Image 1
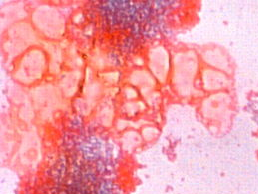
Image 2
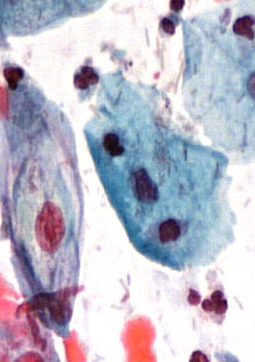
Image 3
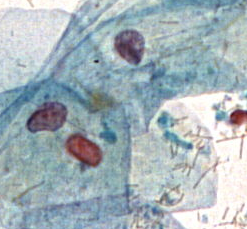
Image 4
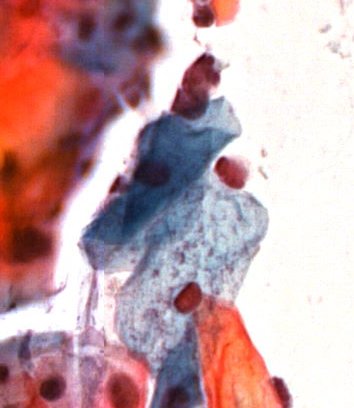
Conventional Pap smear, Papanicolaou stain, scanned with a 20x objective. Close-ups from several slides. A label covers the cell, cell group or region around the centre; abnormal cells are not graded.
{"image_1": "not interpretable", "image_2": "normal cells (NILM)", "image_3": "normal cells (NILM)", "image_4": "normal cells (NILM)"}